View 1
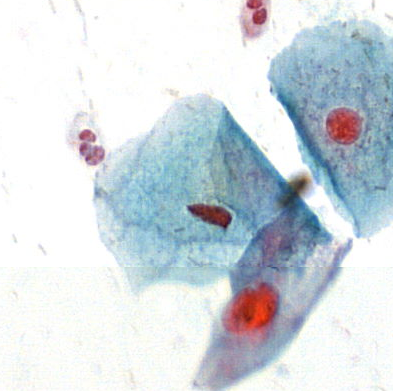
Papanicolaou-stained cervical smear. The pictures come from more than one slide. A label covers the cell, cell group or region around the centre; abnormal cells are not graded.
Screening result: normal, NILM
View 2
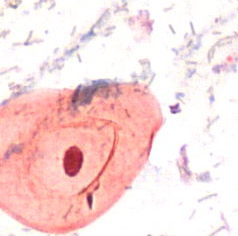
Screening result: normal, NILM
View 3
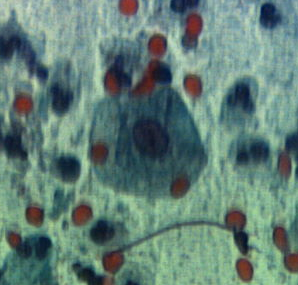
Screening result: unsuitable for assessment
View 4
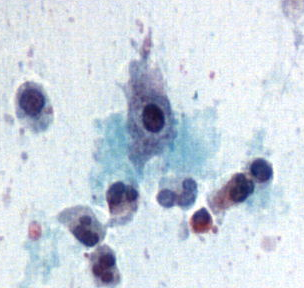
Screening result: unsuitable for assessment
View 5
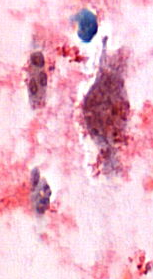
Screening result: unsuitable for assessment